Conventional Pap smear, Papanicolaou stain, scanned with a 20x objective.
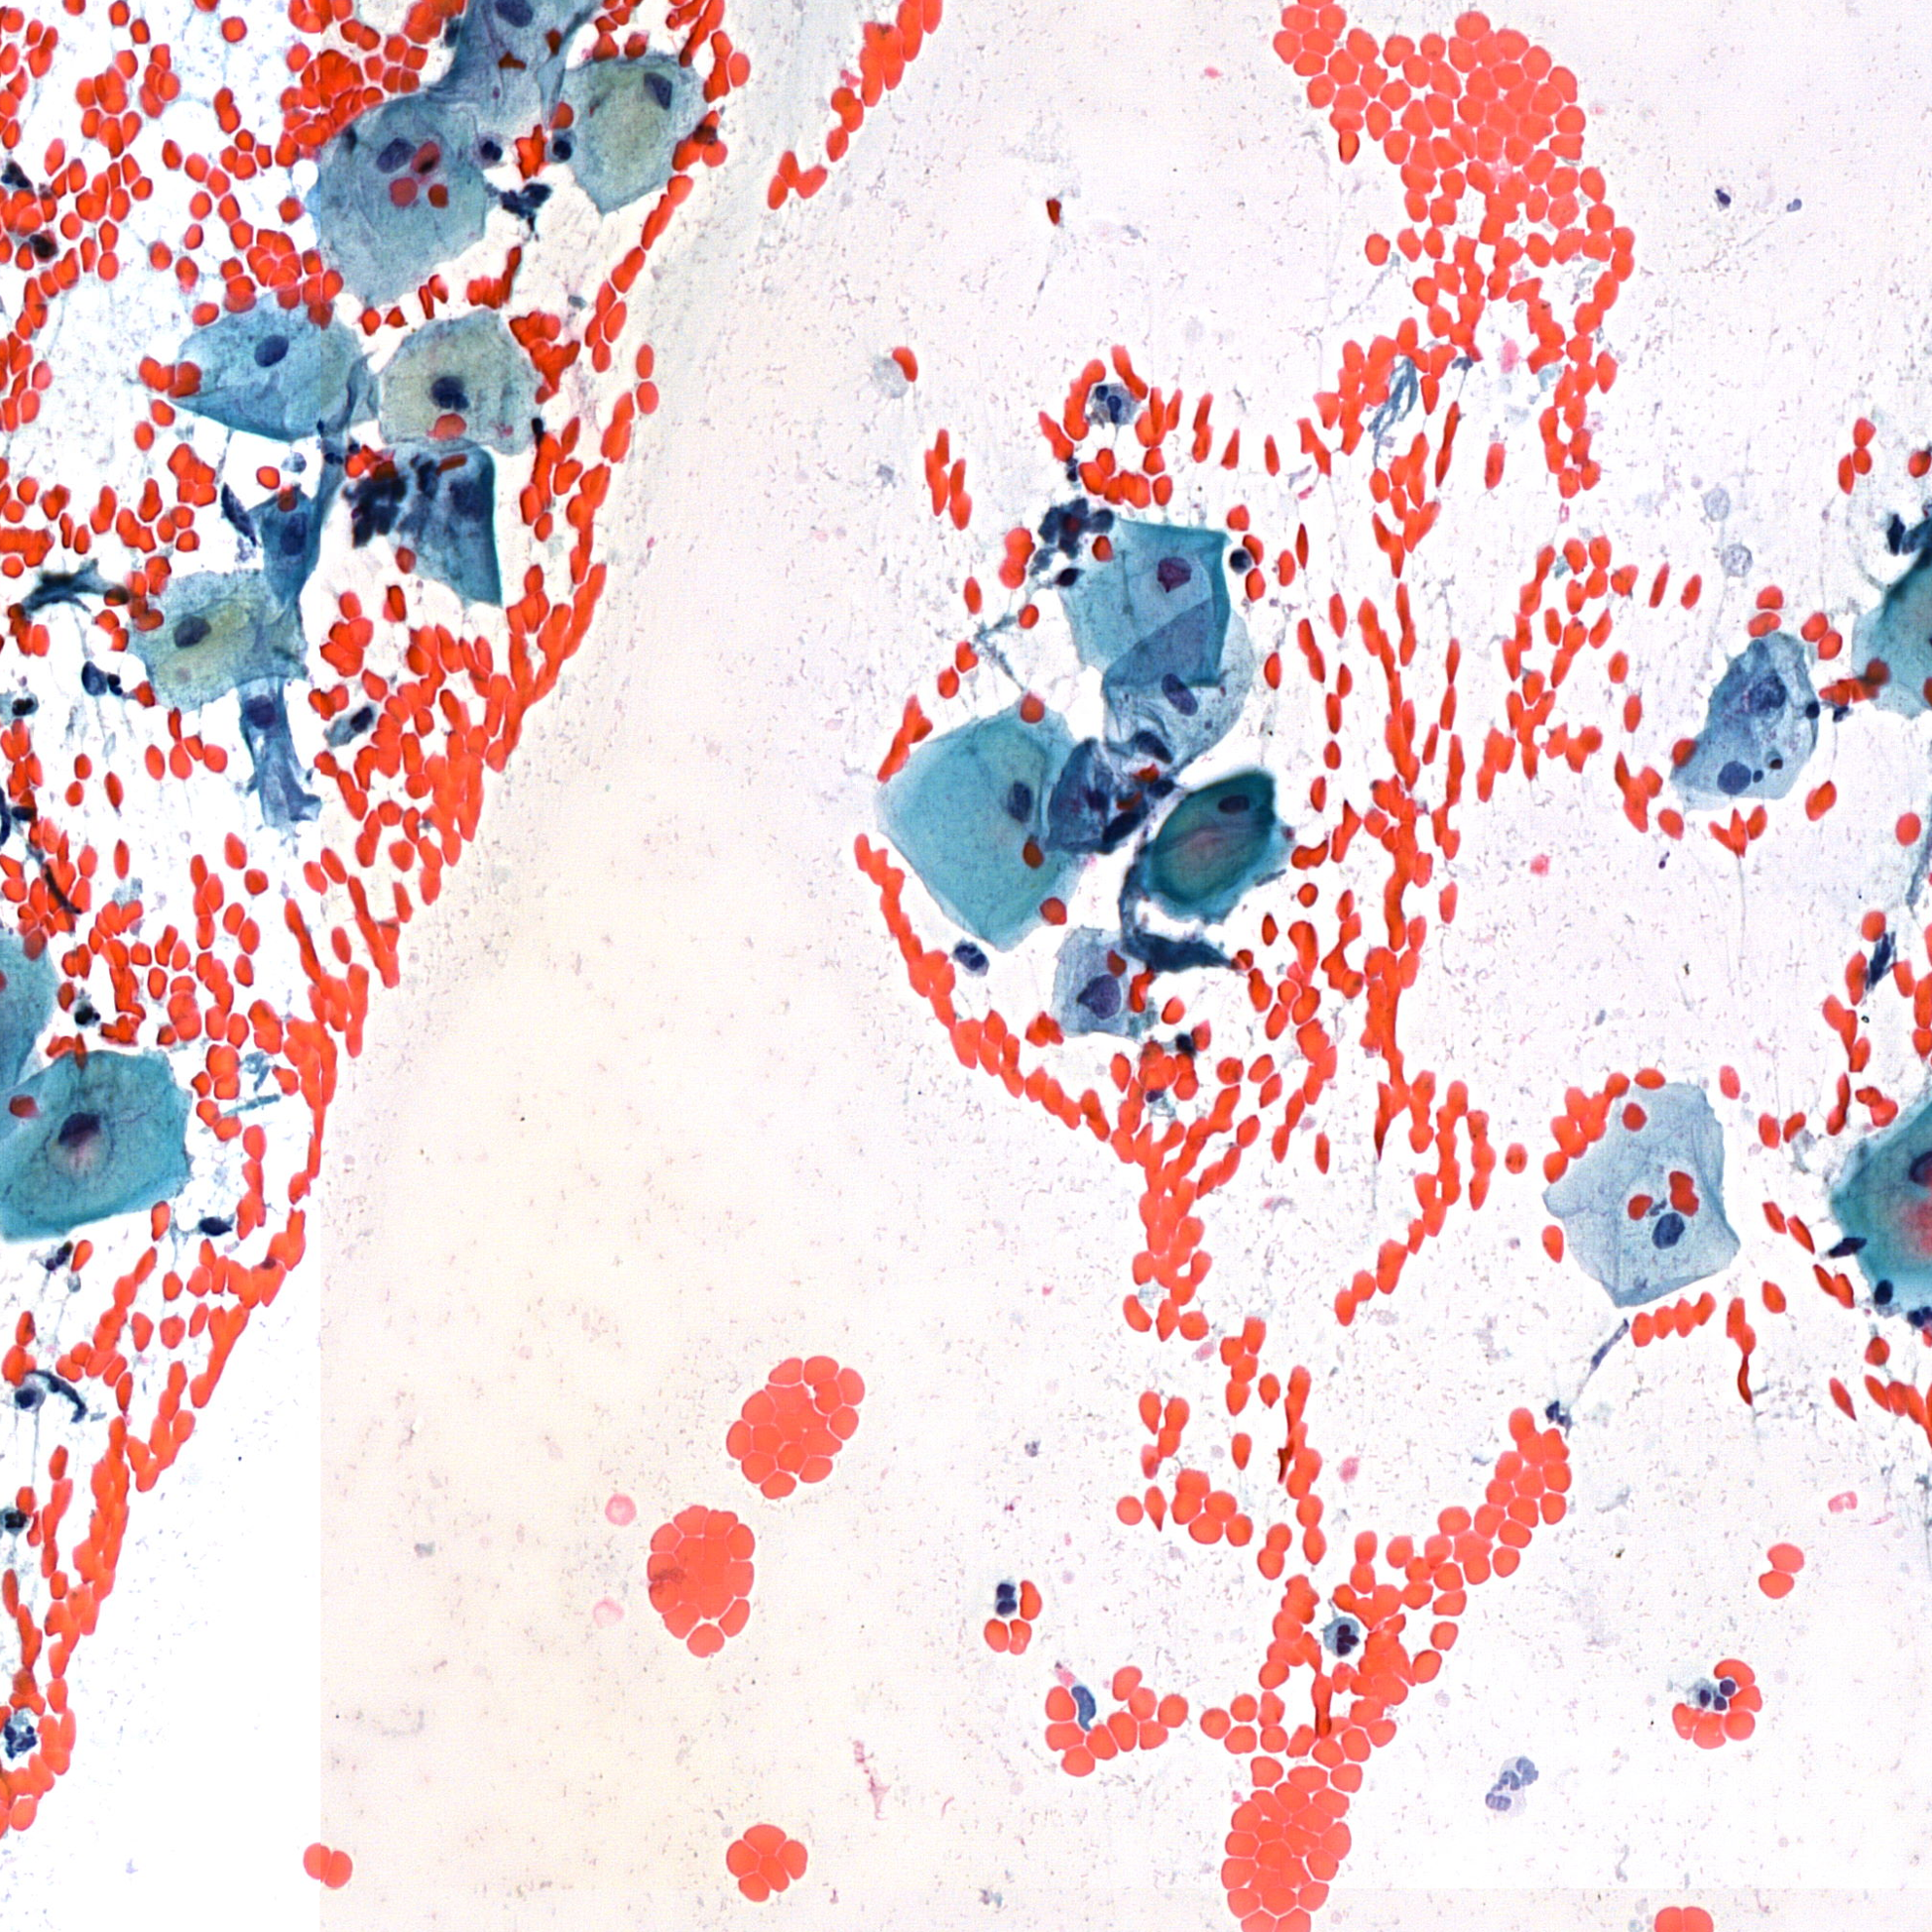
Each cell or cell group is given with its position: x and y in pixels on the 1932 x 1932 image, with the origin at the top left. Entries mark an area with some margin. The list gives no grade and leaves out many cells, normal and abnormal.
Normal cells (NILM) at x=717, y=29
Normal cells (NILM) at x=624, y=158
Normal cells (NILM) at x=1361, y=952
Normal cells (NILM) at x=1652, y=1195